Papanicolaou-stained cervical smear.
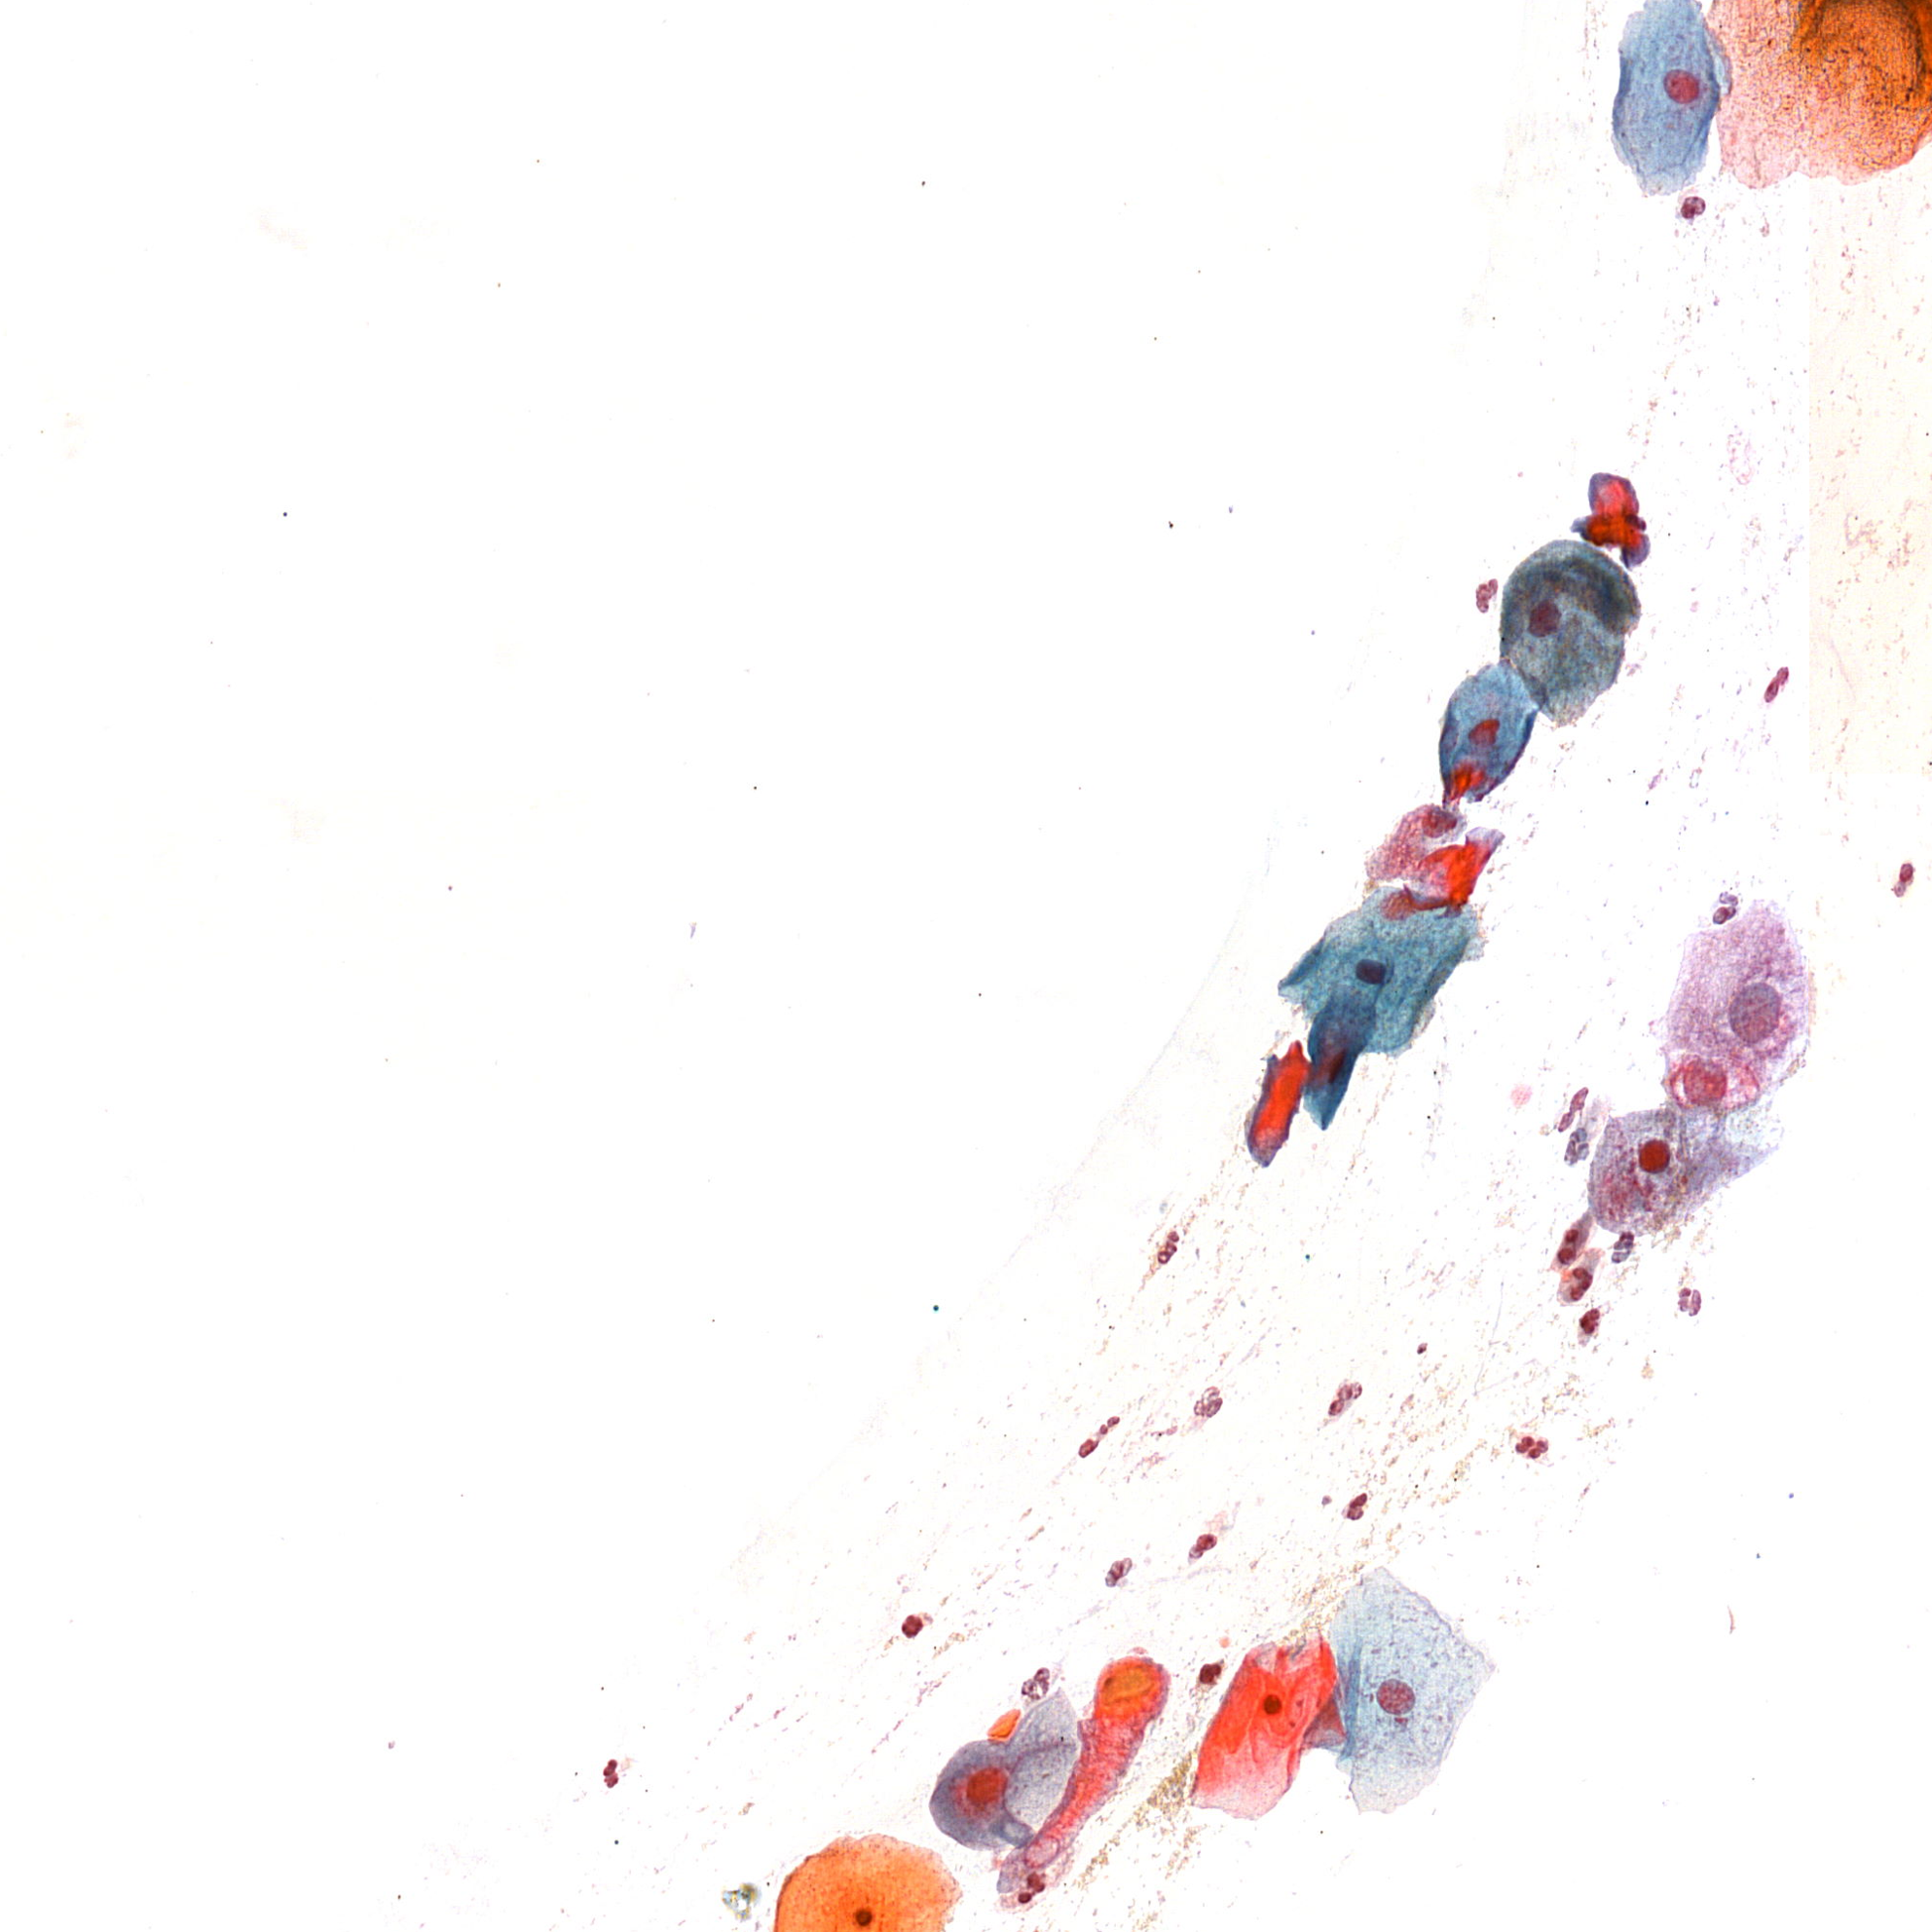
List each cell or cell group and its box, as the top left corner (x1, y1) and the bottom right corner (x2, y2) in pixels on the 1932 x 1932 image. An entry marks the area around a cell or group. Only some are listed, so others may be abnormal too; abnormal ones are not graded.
1. Abnormal cells (epithelial cell abnormality): x1=1573, y1=816, x2=1894, y2=1215
2. Negative for intraepithelial lesion or malignancy (NILM): x1=847, y1=1625, x2=1215, y2=1932